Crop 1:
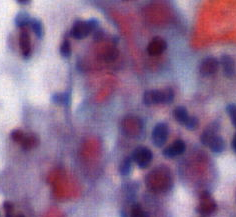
Digitized Pap smear, conventional preparation.
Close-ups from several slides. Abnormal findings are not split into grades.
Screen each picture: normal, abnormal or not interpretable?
Not suitable for evaluation.
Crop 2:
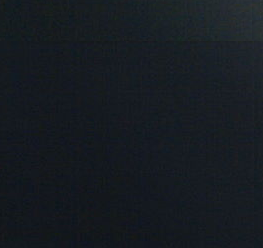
Read as not suitable for evaluation.
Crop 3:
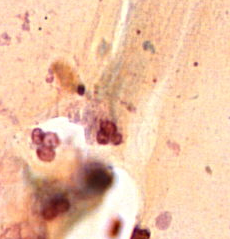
Interpretation: epithelial cell abnormality.
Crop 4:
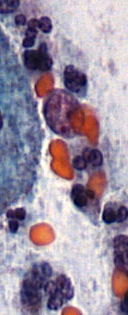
Not suitable for evaluation.
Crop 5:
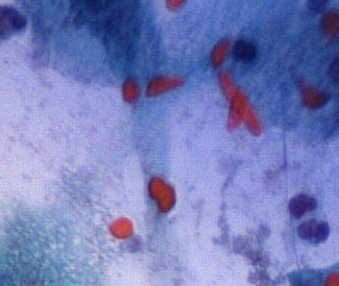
Interpretation: not suitable for evaluation.
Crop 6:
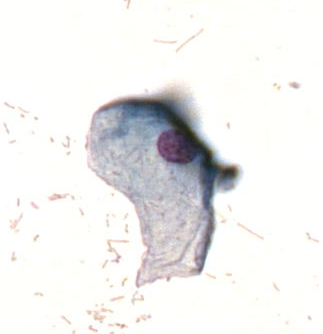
Seen here: normal, NILM.